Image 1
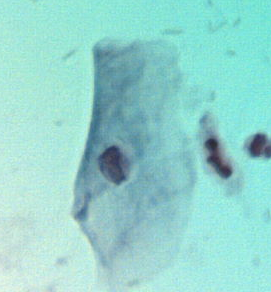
Digitized Pap smear, conventional preparation.
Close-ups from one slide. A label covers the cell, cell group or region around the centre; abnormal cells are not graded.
Seen here: normal cells (NILM).
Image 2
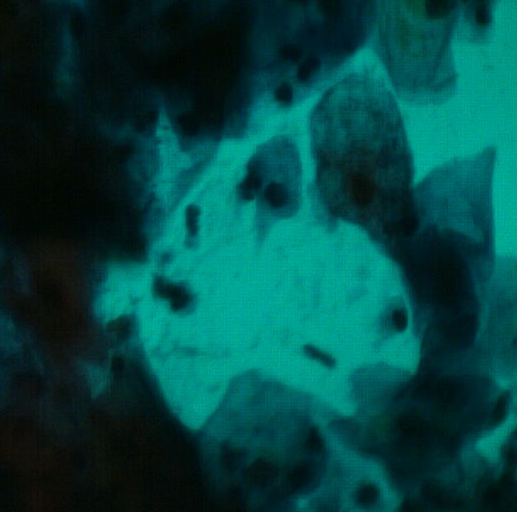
Unsuitable for assessment.
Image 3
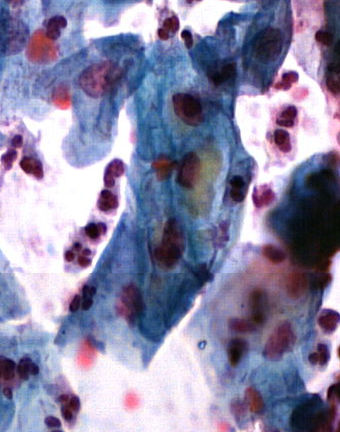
Normal cells (NILM).
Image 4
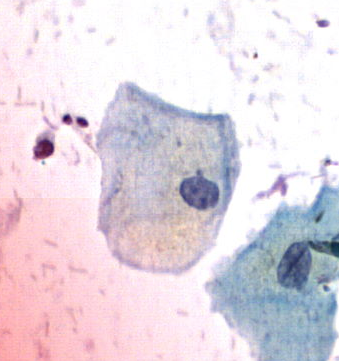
Seen here: normal cells (NILM).
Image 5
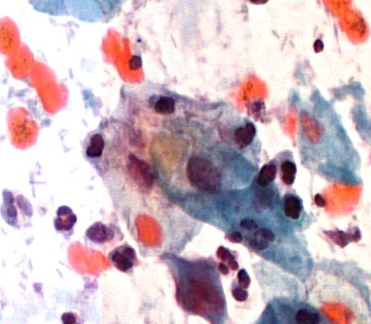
Interpretation: normal cells (NILM).
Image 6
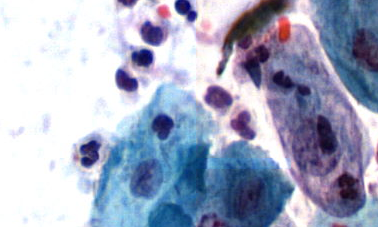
Interpretation: abnormal epithelial cells.
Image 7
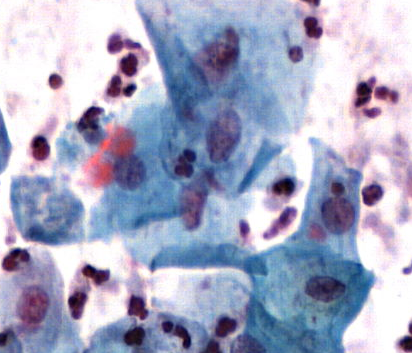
Normal cells (NILM).
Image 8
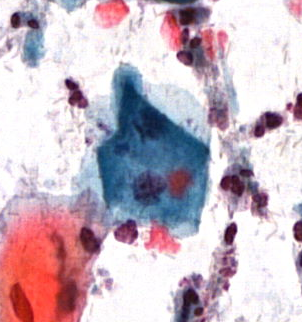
Read as normal cells (NILM).